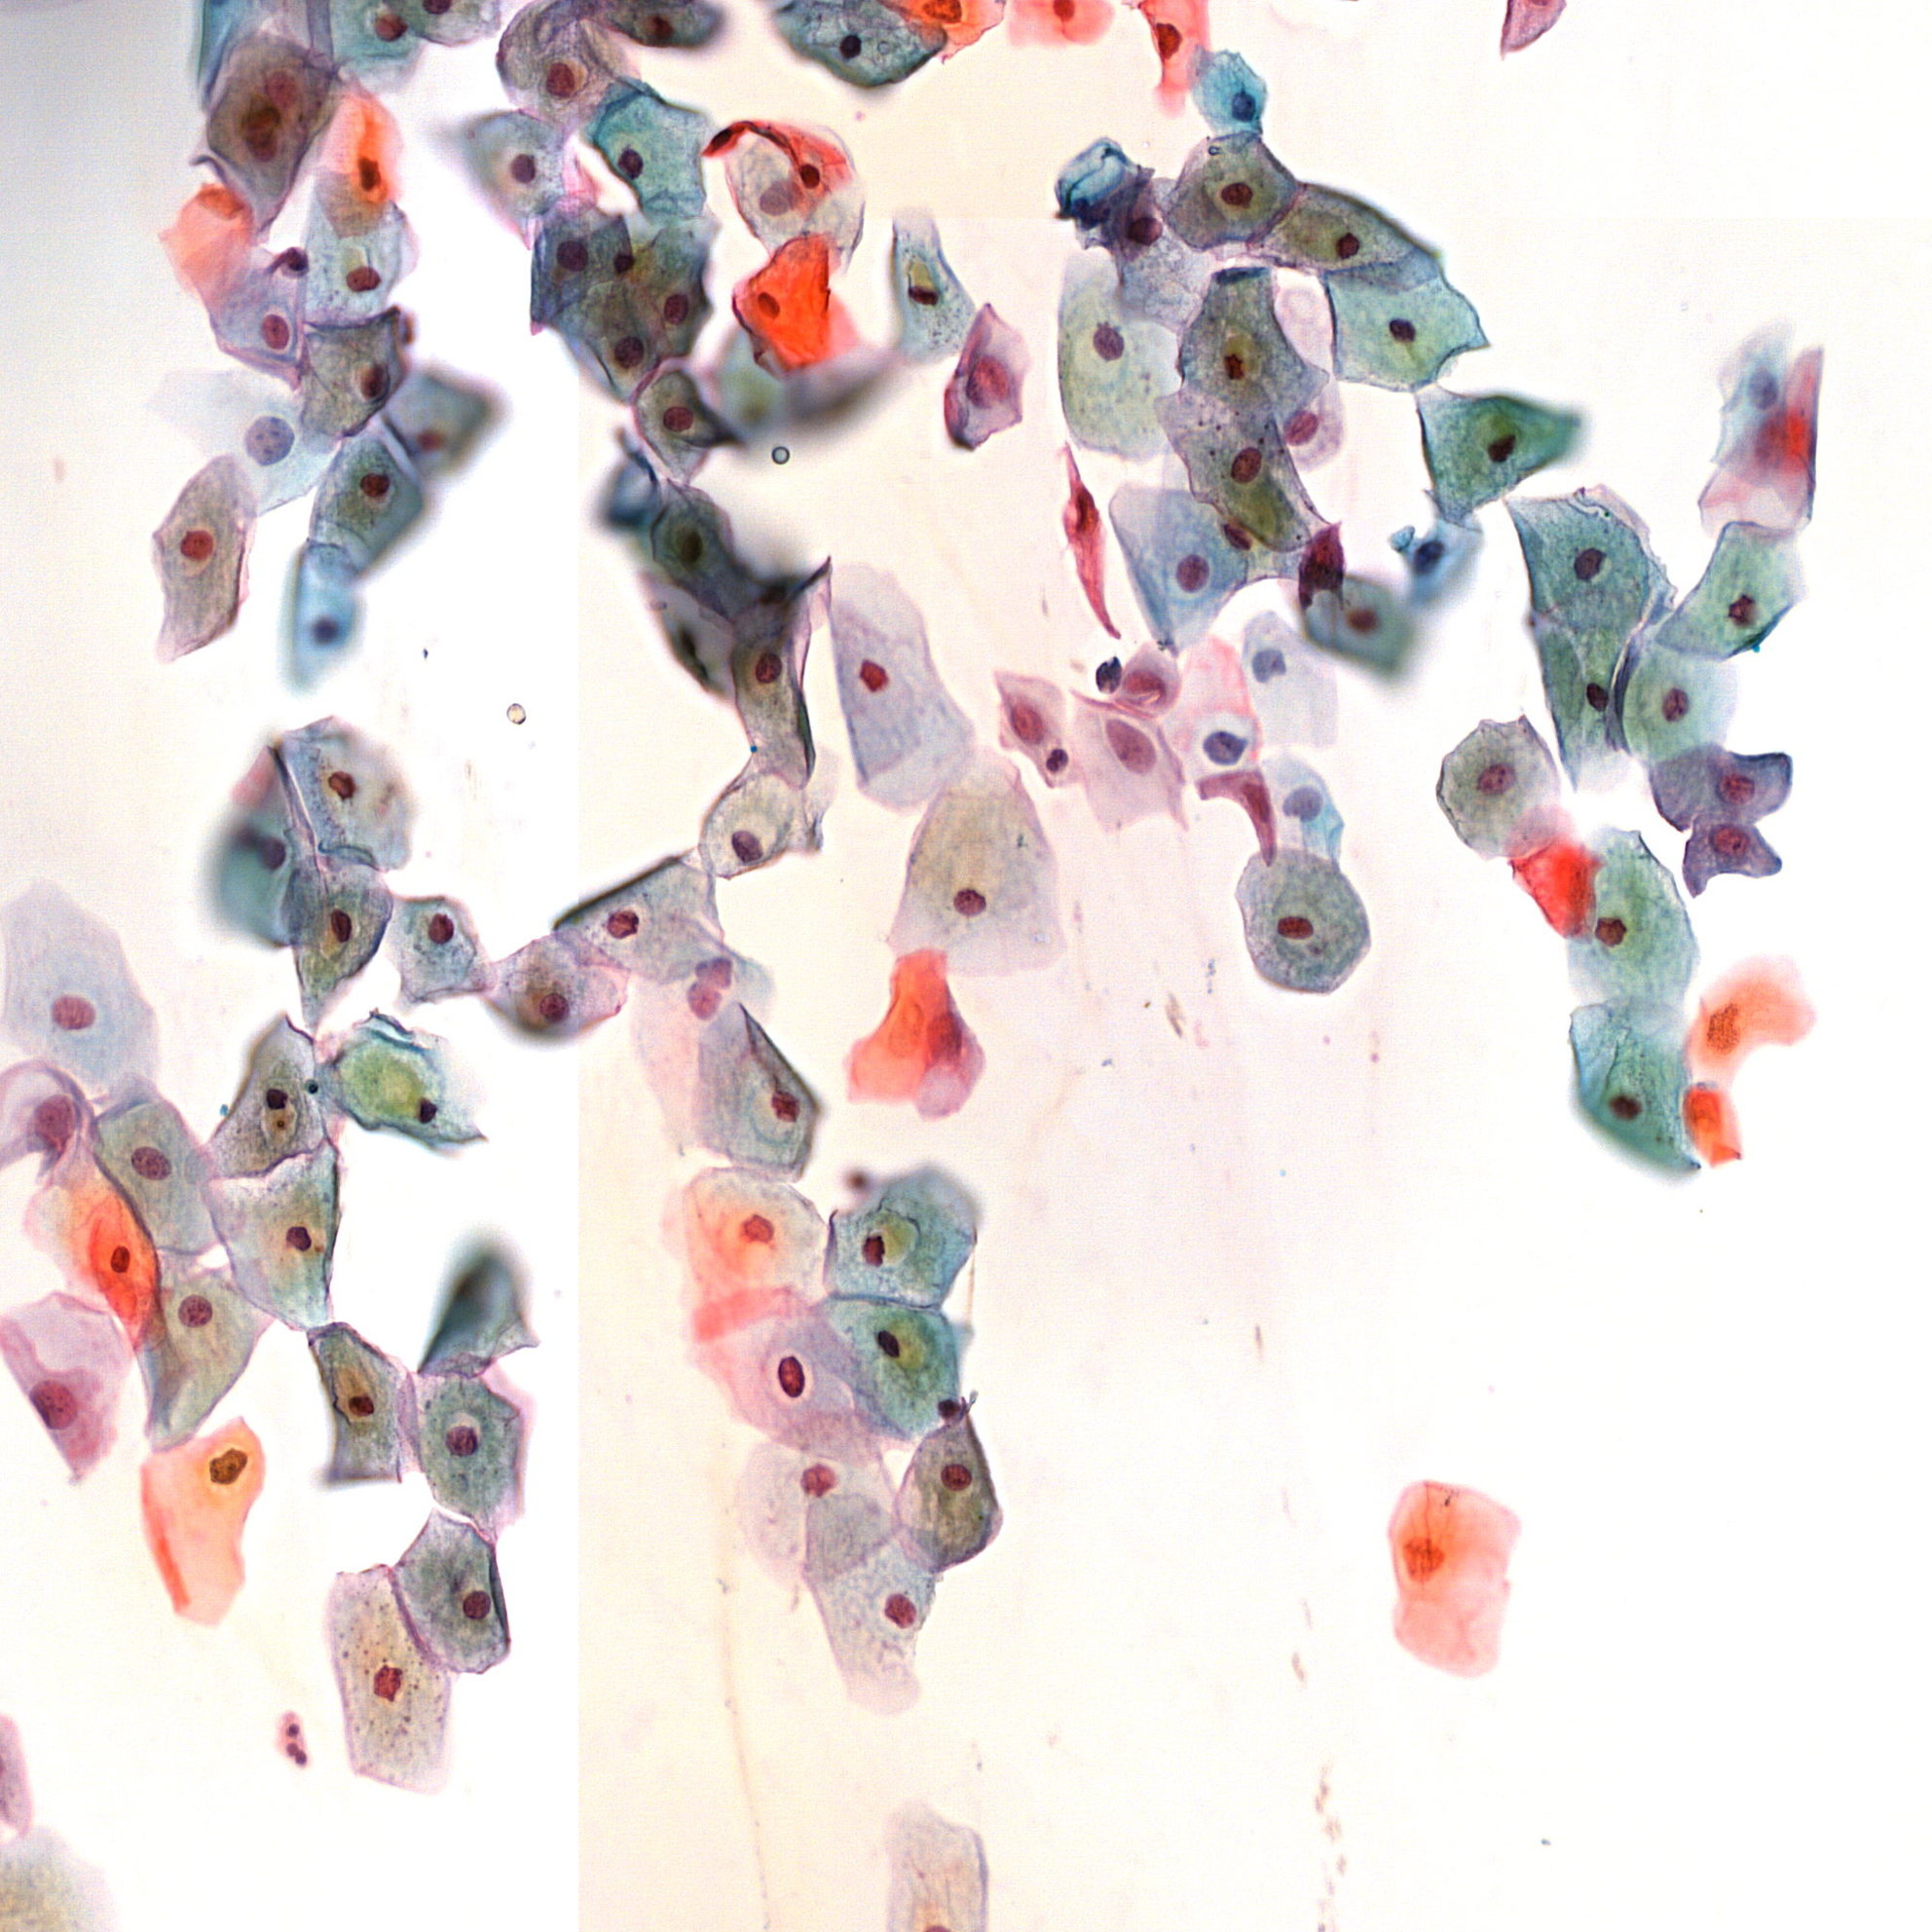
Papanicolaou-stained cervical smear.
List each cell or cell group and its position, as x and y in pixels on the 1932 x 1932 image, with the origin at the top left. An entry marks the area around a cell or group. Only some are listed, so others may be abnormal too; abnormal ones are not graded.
1. Normal cells (NILM): x=960, y=21
2. Normal cells (NILM): x=1501, y=455
3. Normal cells (NILM): x=1767, y=461
4. Normal cells (NILM): x=206, y=548
5. Normal cells (NILM): x=1616, y=582
6. Not interpretable: x=320, y=642
7. Normal cells (NILM): x=769, y=804
8. Normal cells (NILM): x=313, y=833
9. Normal cells (NILM): x=1558, y=876
10. Normal cells (NILM): x=1667, y=1059
11. Normal cells (NILM): x=286, y=1079
12. Normal cells (NILM): x=827, y=1332
13. Normal cells (NILM): x=398, y=1410
14. Normal cells (NILM): x=198, y=1521
15. Normal cells (NILM): x=1446, y=1574
16. Normal cells (NILM): x=397, y=1674